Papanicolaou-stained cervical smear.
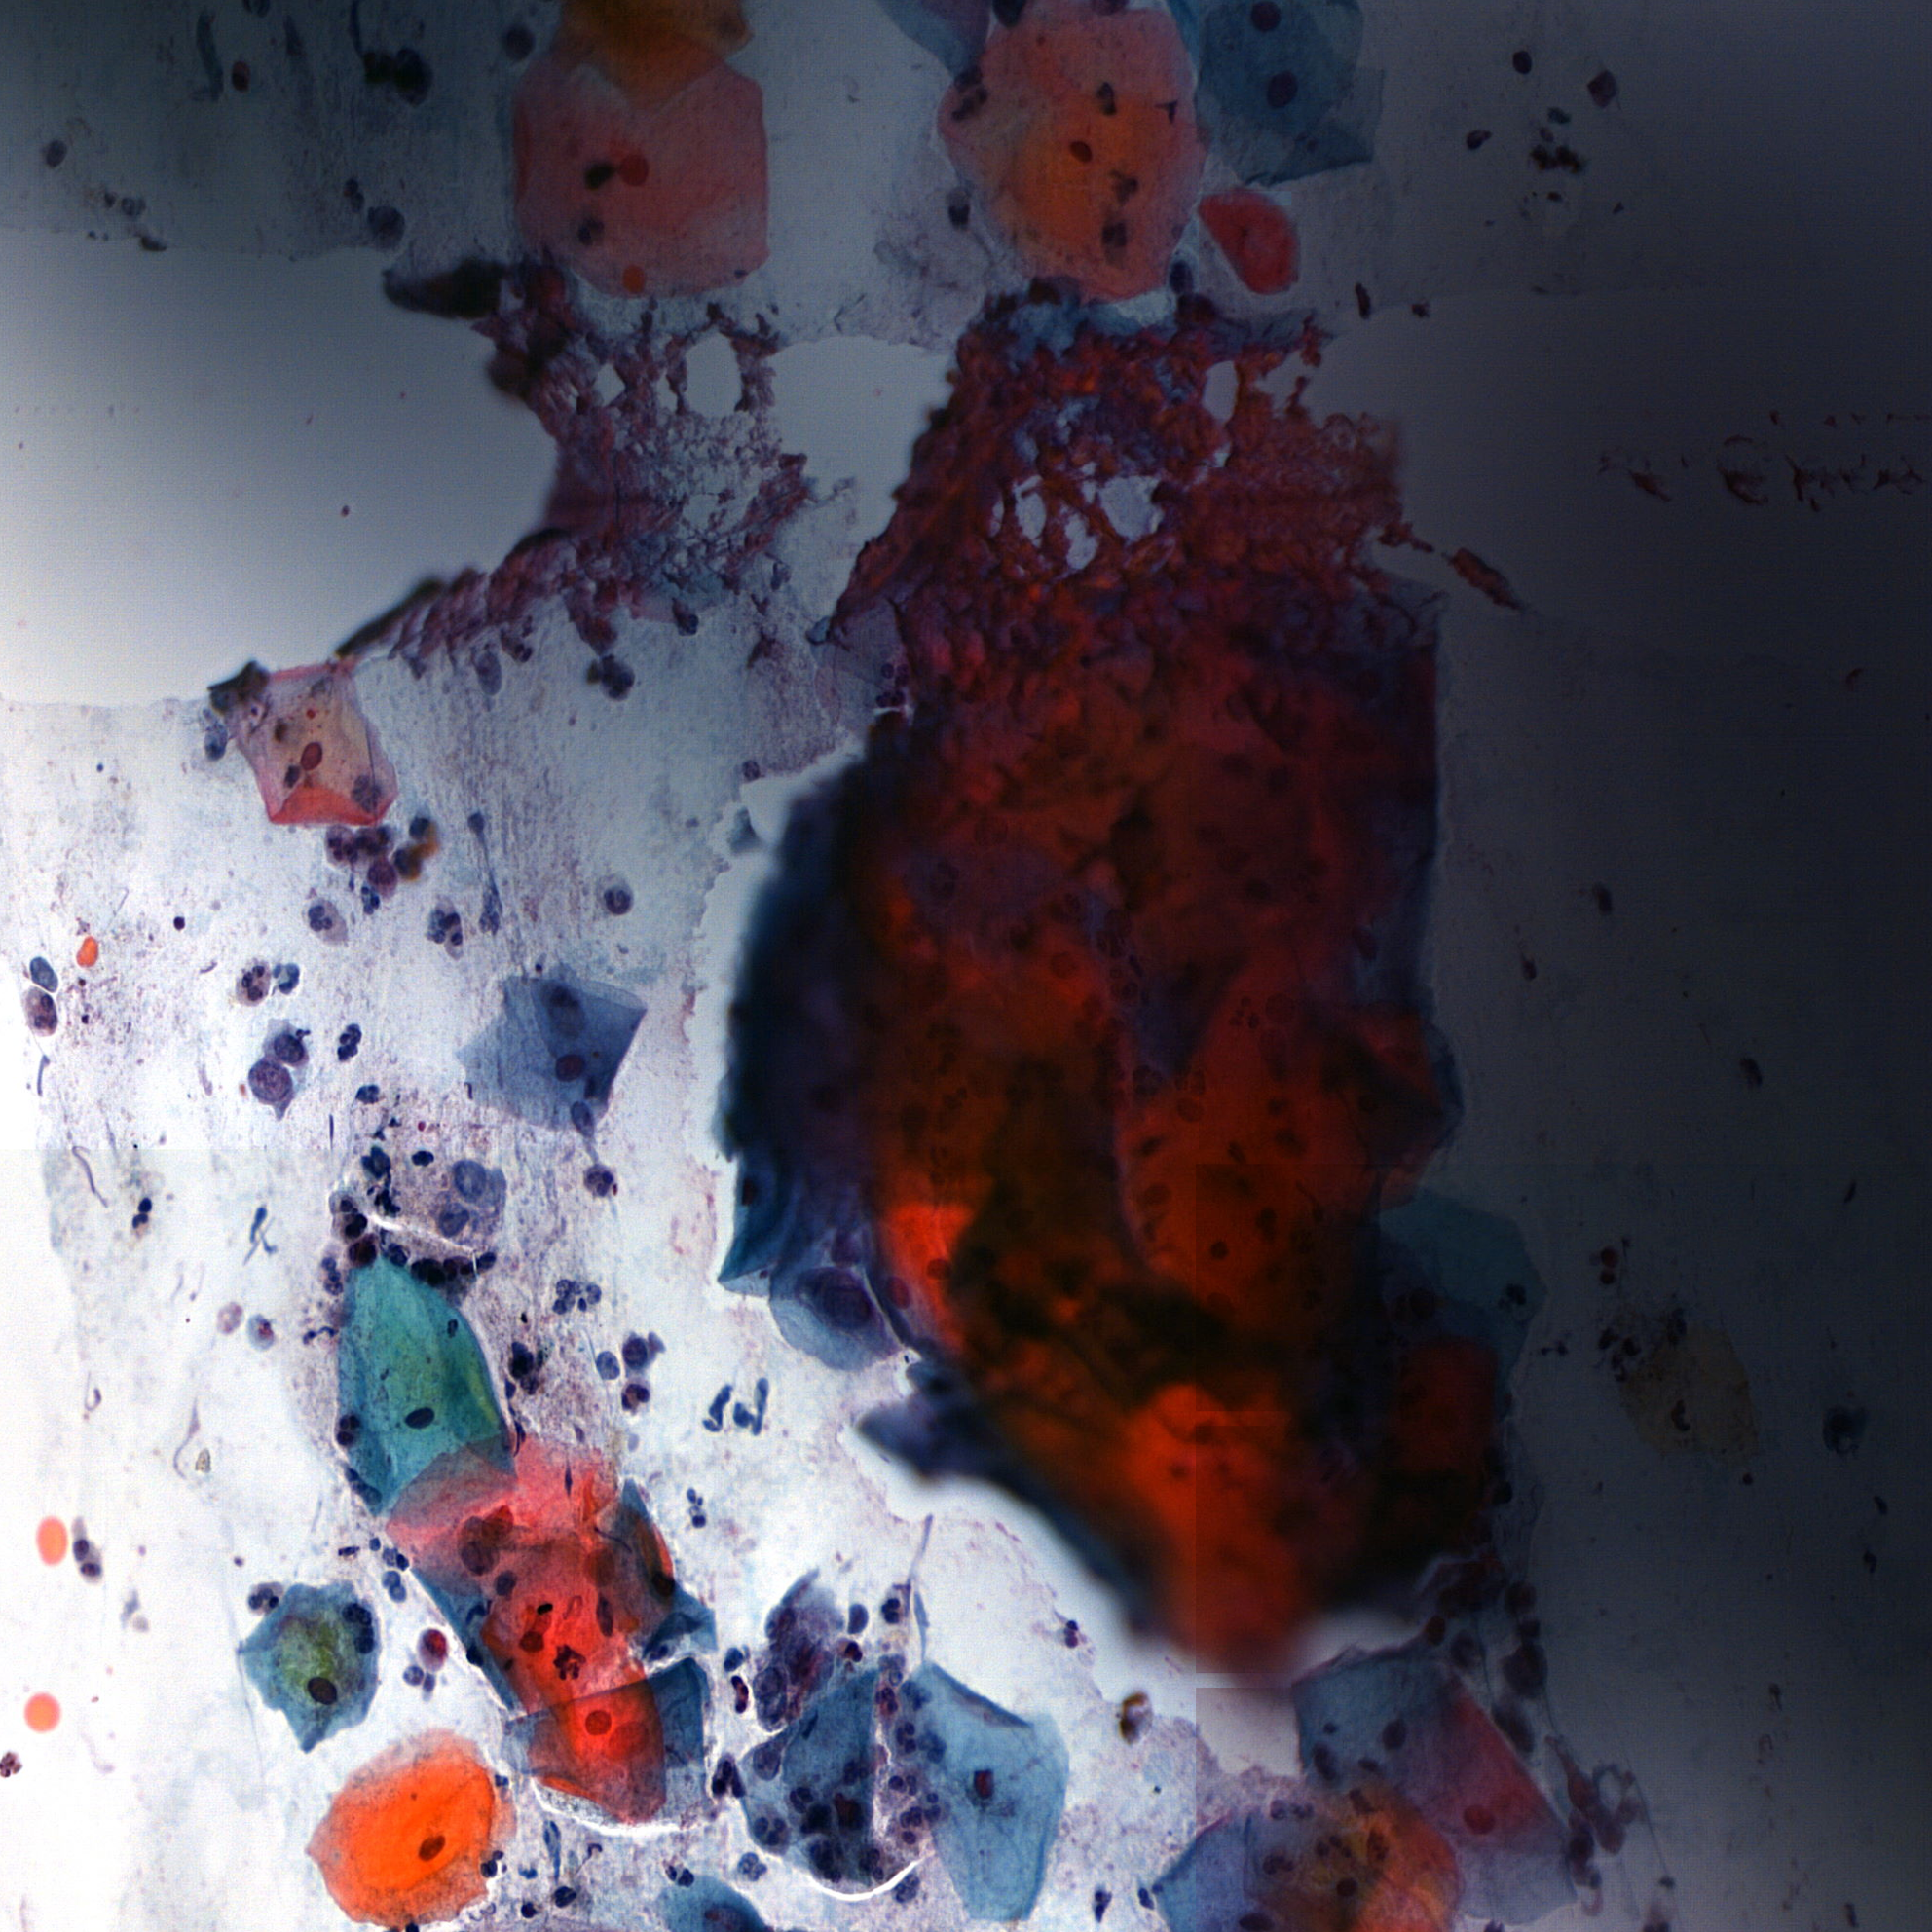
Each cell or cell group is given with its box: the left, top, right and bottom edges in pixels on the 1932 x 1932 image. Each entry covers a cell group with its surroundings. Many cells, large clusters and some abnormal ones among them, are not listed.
Not suitable for evaluation: left=612, top=0, right=840, bottom=162; left=1223, top=1707, right=1560, bottom=1932